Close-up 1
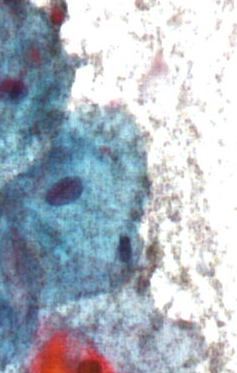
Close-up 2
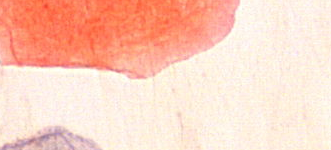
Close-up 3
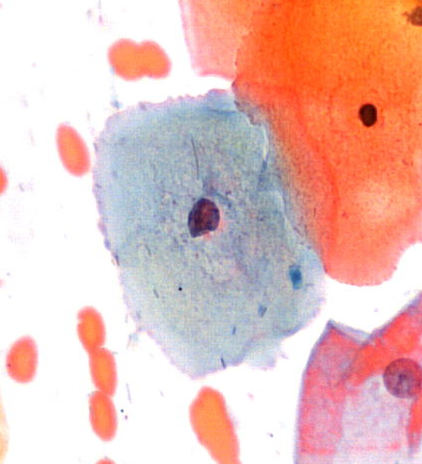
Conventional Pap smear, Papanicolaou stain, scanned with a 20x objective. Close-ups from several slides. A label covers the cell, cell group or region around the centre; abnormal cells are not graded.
Close-up 1: negative for intraepithelial lesion or malignancy (NILM)
Close-up 2: unsuitable for assessment
Close-up 3: negative for intraepithelial lesion or malignancy (NILM)